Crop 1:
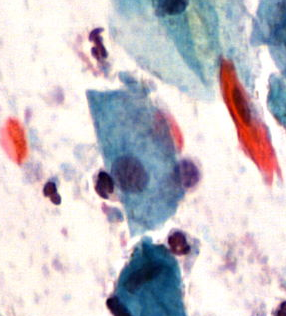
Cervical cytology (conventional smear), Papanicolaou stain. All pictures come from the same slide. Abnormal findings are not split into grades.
Seen here: negative for intraepithelial lesion or malignancy (NILM).
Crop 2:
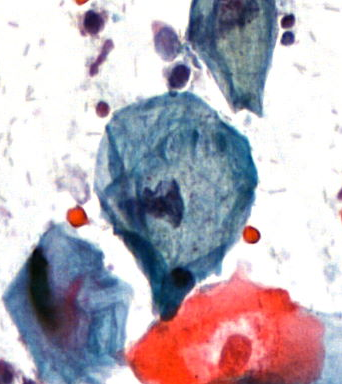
Interpretation: abnormal epithelial cells.